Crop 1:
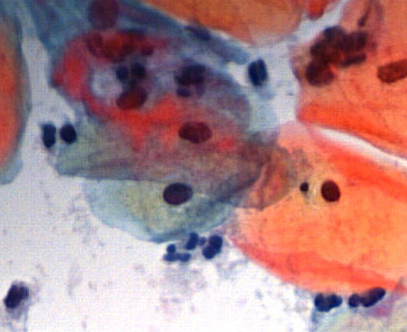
Conventional Pap smear, Papanicolaou stain, scanned with a 20x objective.
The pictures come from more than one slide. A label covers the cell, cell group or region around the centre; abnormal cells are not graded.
Classified as normal, NILM.
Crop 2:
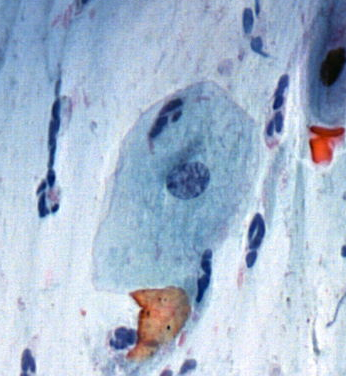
Normal, NILM.
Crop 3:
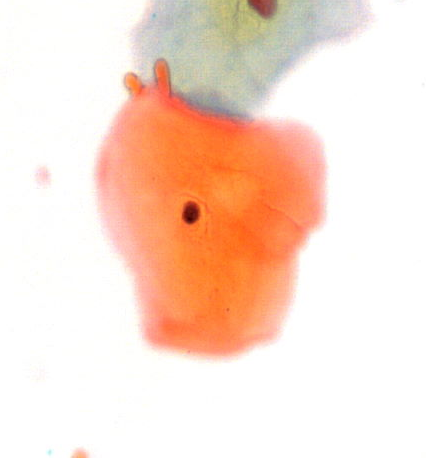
Normal, NILM.
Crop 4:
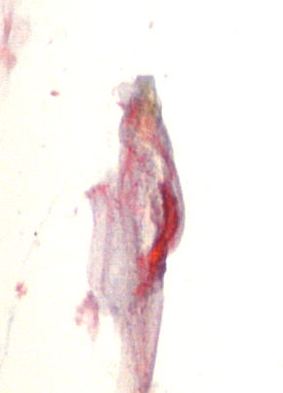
Interpretation: unsuitable for assessment.
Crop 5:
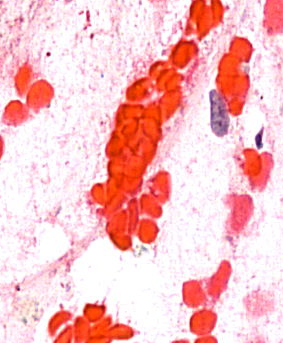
Interpretation: unsuitable for assessment.
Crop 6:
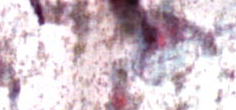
Read as unsuitable for assessment.
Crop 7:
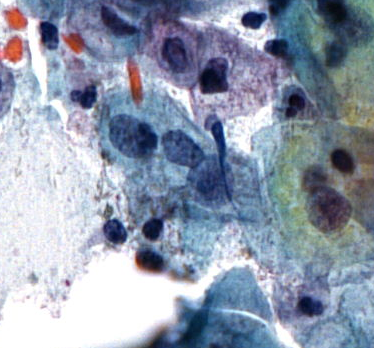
Interpretation: abnormal epithelial cells.
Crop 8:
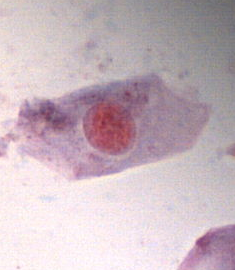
Seen here: abnormal epithelial cells.